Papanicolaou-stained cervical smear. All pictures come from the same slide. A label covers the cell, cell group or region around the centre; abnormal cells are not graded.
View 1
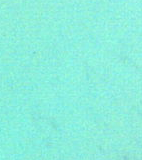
Seen here: not suitable for evaluation.
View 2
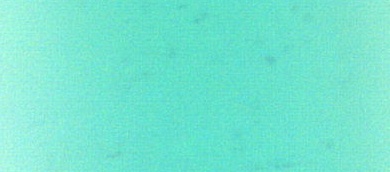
Read as not suitable for evaluation.
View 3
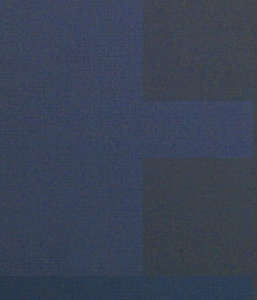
Read as not suitable for evaluation.
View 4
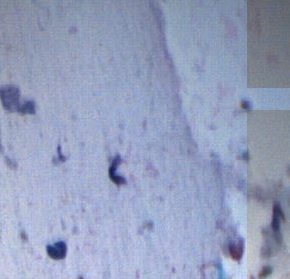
Not suitable for evaluation.
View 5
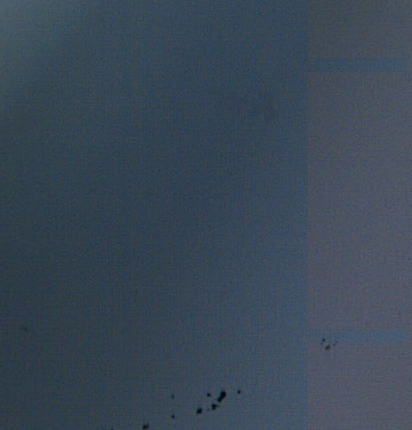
Classified as not suitable for evaluation.